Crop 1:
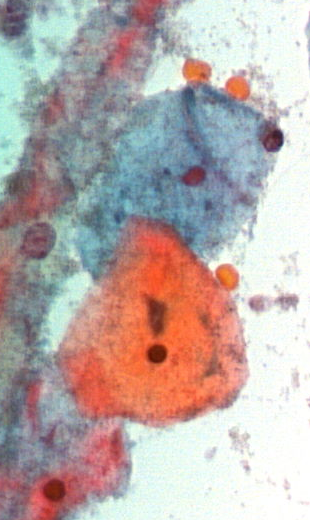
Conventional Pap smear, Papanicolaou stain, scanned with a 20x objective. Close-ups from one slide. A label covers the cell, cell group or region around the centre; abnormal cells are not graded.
Interpretation: negative for intraepithelial lesion or malignancy (NILM).
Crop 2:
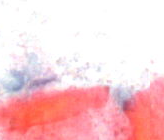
Read as not interpretable.
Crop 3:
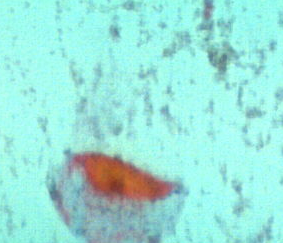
Classified as not interpretable.
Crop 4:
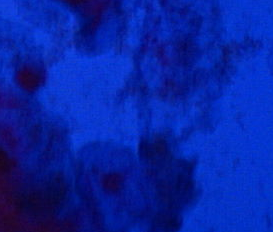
Classified as not interpretable.